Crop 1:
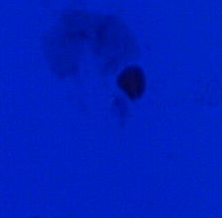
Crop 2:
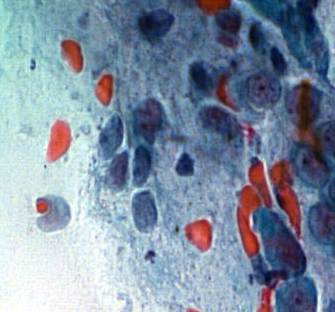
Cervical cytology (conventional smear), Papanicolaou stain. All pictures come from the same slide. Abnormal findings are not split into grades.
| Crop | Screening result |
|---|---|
| 1 | not interpretable |
| 2 | no epithelial abnormality (NILM) |